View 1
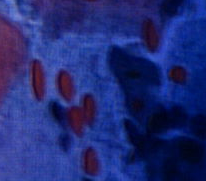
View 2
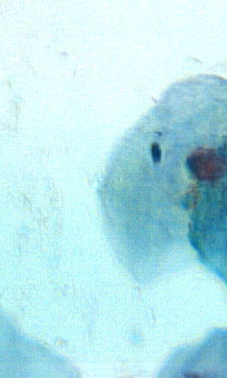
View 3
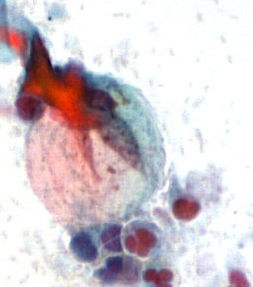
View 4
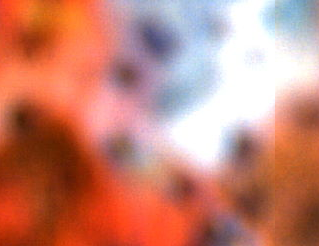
Conventional Pap smear, Papanicolaou stain, scanned with a 20x objective.
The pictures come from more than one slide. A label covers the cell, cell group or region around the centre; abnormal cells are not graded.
View 1: not suitable for evaluation
View 2: negative for intraepithelial lesion or malignancy (NILM)
View 3: not suitable for evaluation
View 4: not suitable for evaluation